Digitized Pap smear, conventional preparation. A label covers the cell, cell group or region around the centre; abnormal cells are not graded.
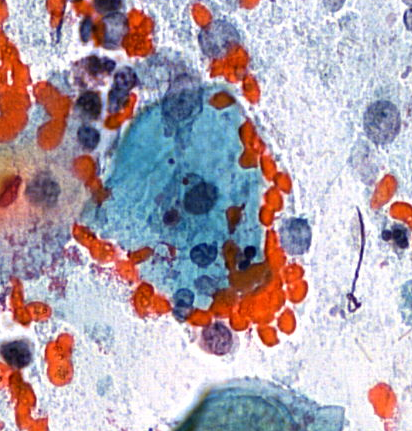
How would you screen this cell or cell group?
Negative for intraepithelial lesion or malignancy (NILM).